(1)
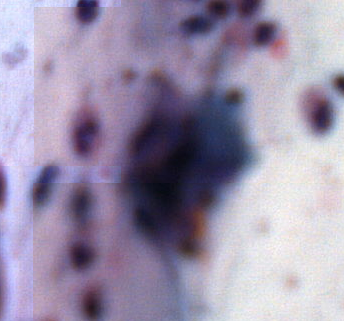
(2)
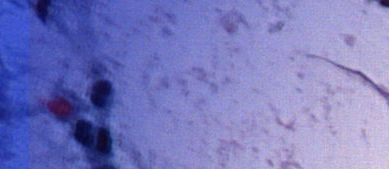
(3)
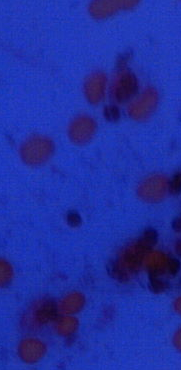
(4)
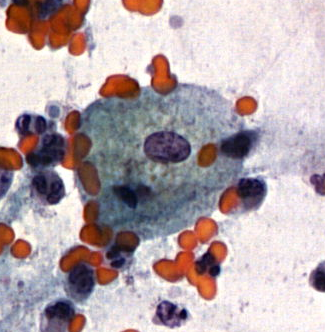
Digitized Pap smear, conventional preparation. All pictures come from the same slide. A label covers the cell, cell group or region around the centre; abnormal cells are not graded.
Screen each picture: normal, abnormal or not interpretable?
Image 1: not interpretable
Image 2: not interpretable
Image 3: not interpretable
Image 4: no epithelial abnormality (NILM)